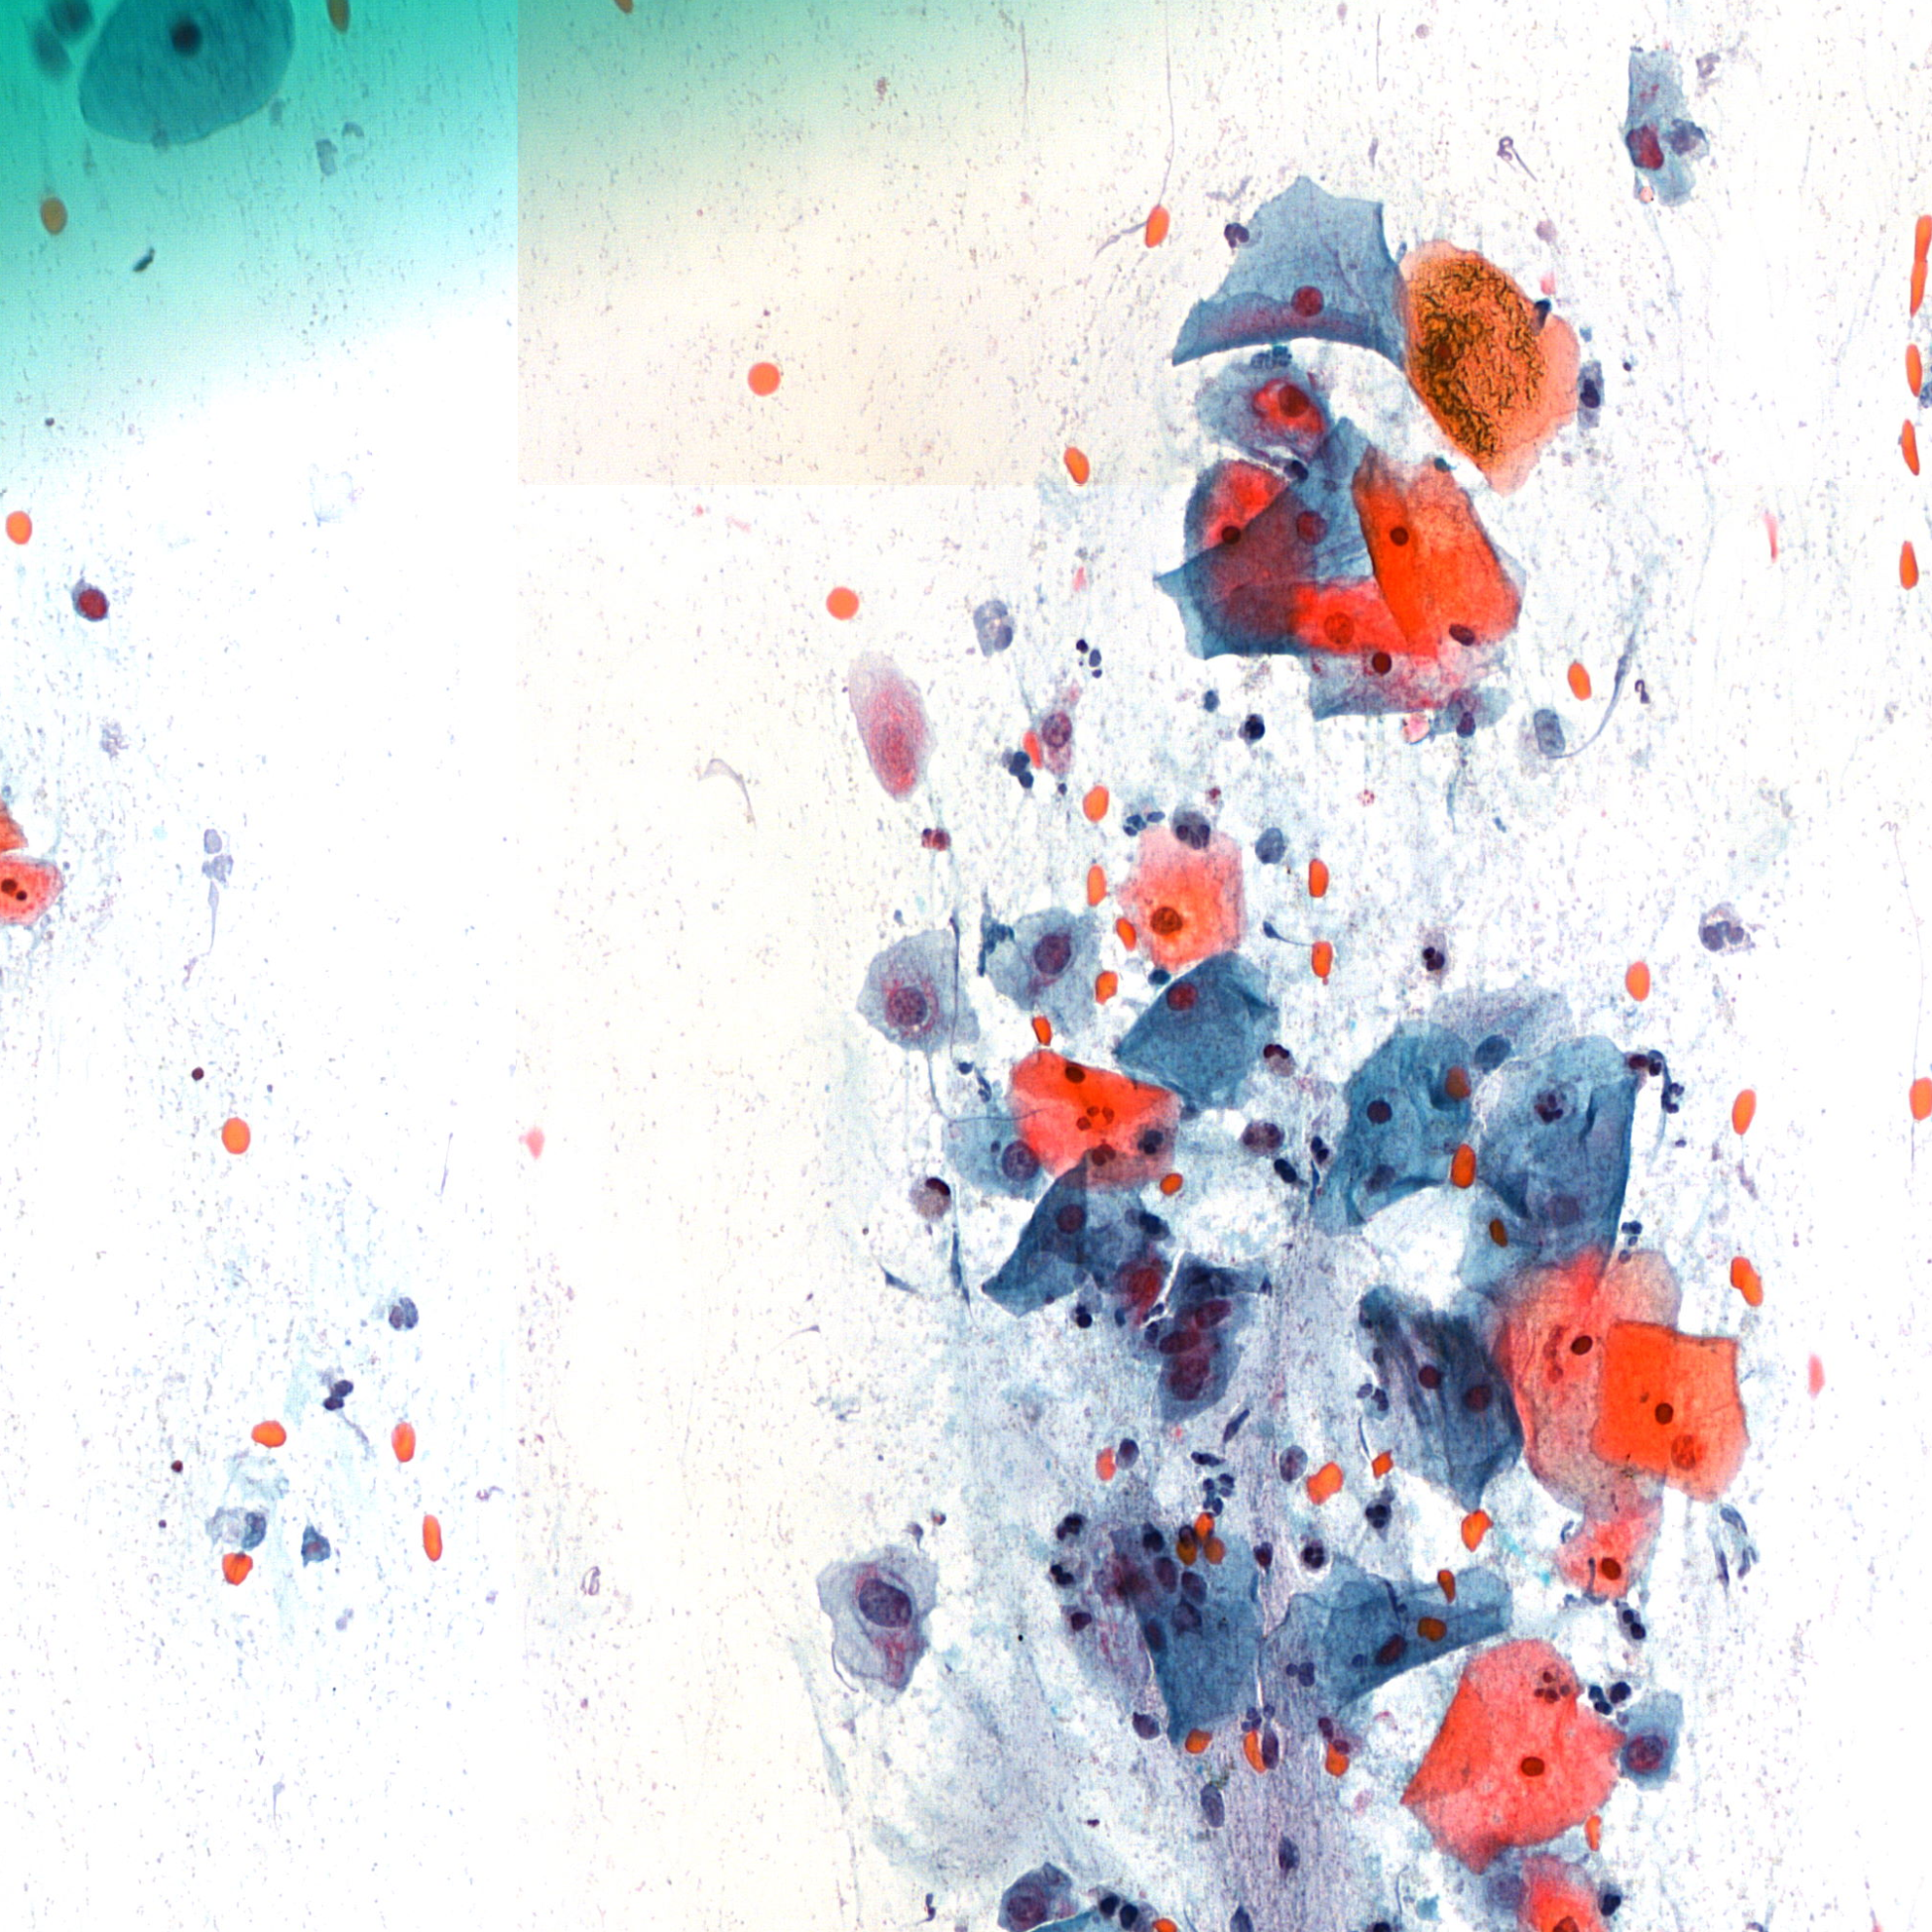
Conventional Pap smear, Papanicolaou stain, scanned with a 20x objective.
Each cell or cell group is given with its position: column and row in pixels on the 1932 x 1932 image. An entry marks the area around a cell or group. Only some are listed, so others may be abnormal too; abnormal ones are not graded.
1. Negative for intraepithelial lesion or malignancy (NILM): column 1197, row 1032
2. Abnormal cells (epithelial cell abnormality): column 880, row 1618